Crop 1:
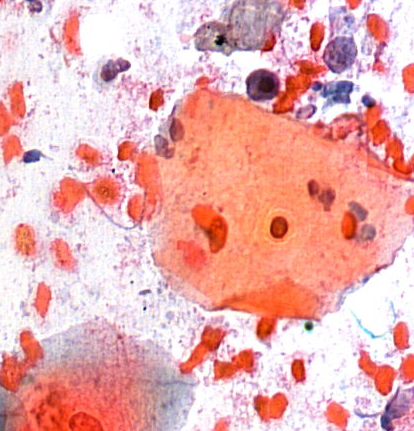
Digitized Pap smear, conventional preparation.
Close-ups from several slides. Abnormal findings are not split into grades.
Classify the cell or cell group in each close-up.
Read as normal cells (NILM).
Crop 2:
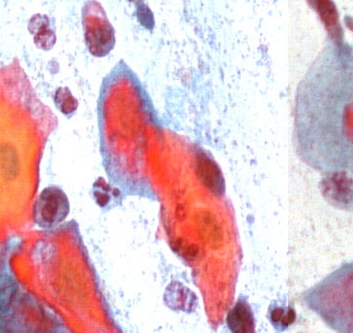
Seen here: normal cells (NILM).
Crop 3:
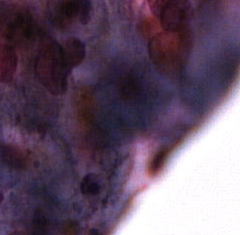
Seen here: abnormal cells (epithelial cell abnormality).
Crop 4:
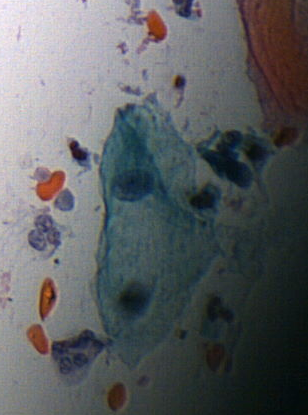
Interpretation: abnormal cells (epithelial cell abnormality).
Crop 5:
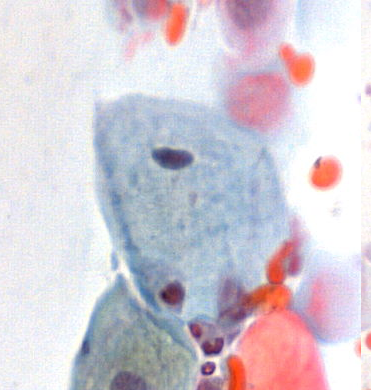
Read as normal cells (NILM).
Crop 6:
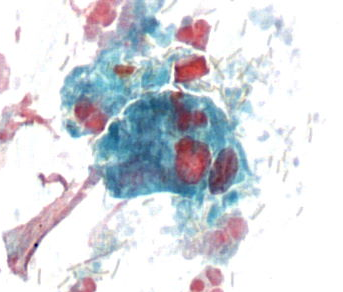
Interpretation: abnormal cells (epithelial cell abnormality).